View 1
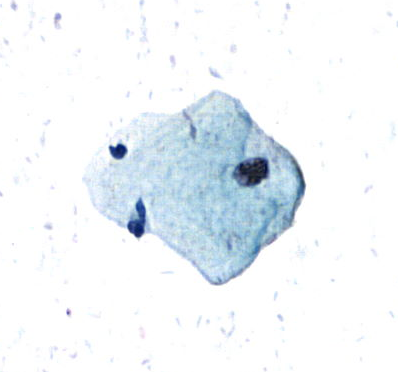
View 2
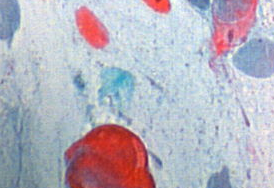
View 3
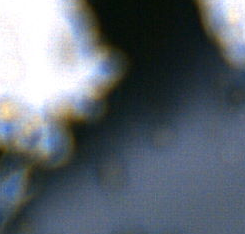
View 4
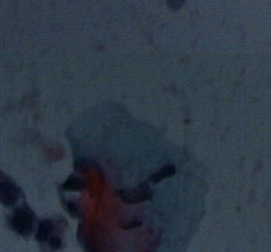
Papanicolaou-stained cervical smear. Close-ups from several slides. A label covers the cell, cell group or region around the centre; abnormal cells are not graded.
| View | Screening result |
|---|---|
| 1 | normal, NILM |
| 2 | not interpretable |
| 3 | not interpretable |
| 4 | not interpretable |